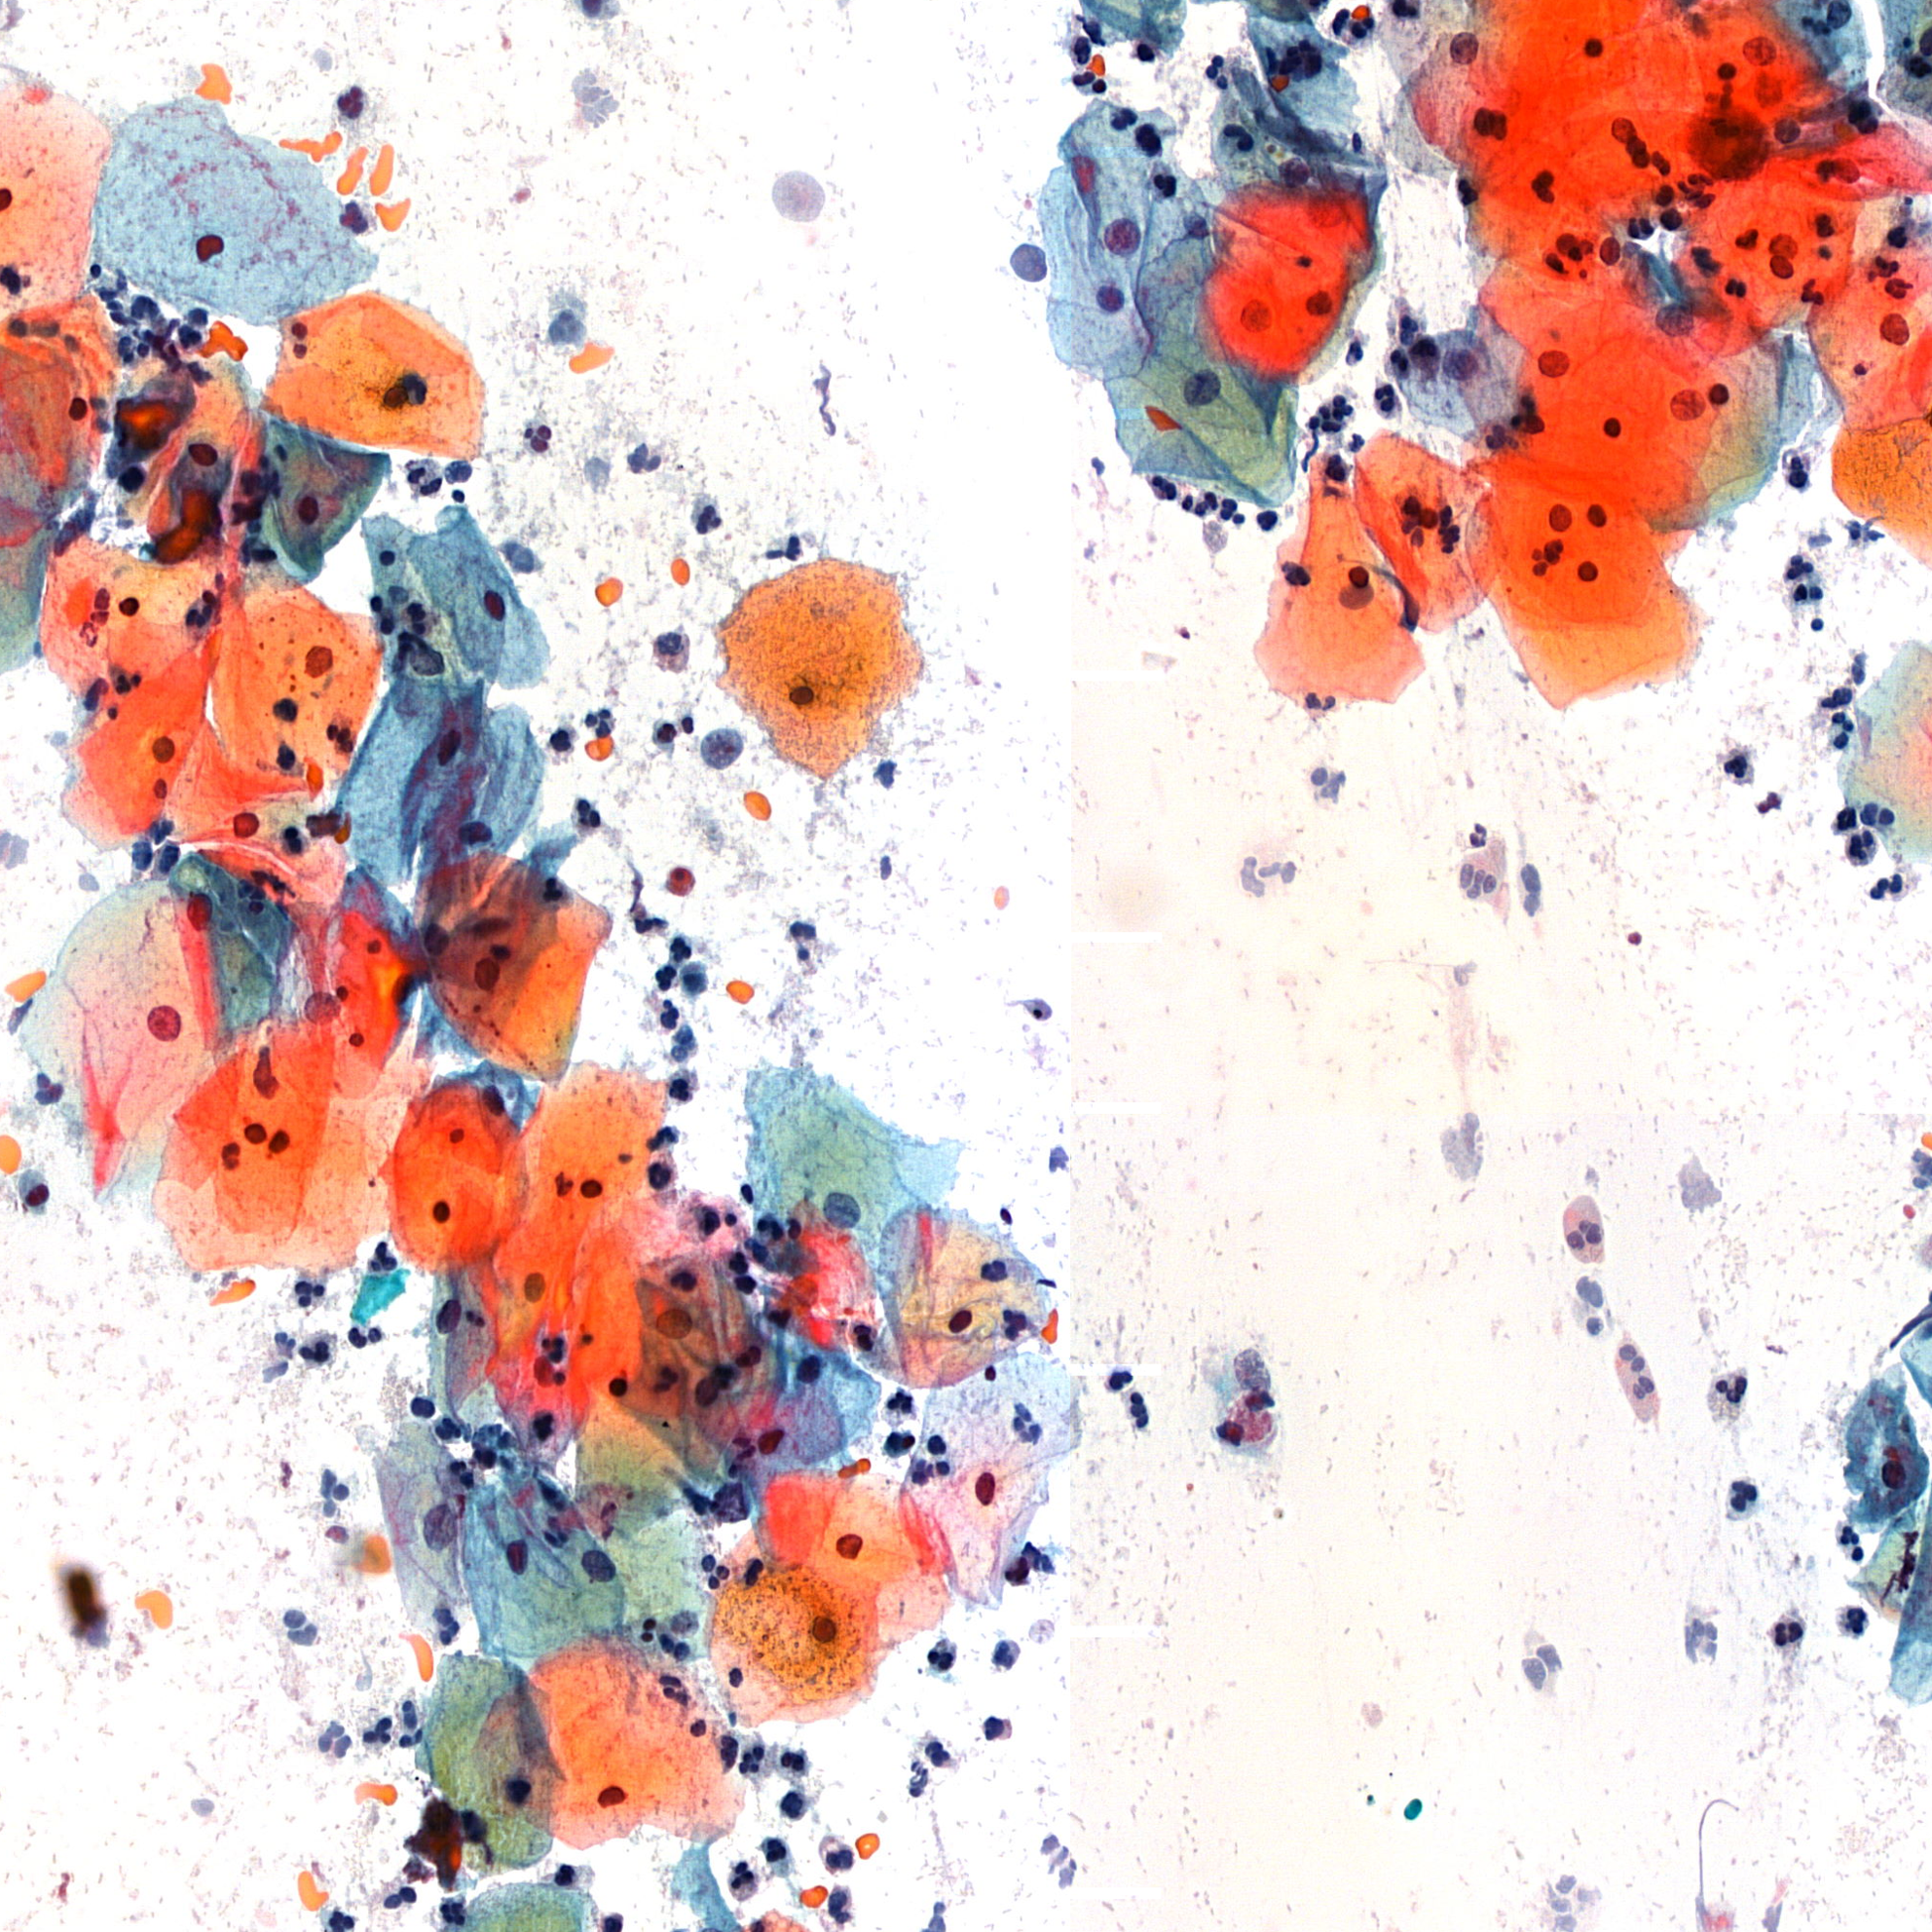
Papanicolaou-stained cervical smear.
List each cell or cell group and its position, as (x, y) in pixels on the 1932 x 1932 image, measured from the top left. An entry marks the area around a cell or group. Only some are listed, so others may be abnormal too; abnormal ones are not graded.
Abnormal epithelial cells: (1920, 1630)
No epithelial abnormality (NILM): (231, 212); (1677, 292); (1168, 305); (1469, 390); (1754, 423); (300, 502); (25, 547); (245, 985); (747, 1349); (1062, 1434); (522, 1913)
Not suitable for evaluation: (1128, 16)